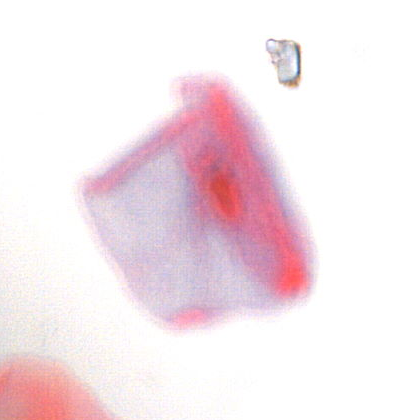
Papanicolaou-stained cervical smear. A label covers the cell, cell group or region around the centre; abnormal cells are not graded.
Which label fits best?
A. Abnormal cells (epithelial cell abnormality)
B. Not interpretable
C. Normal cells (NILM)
B. Not interpretable